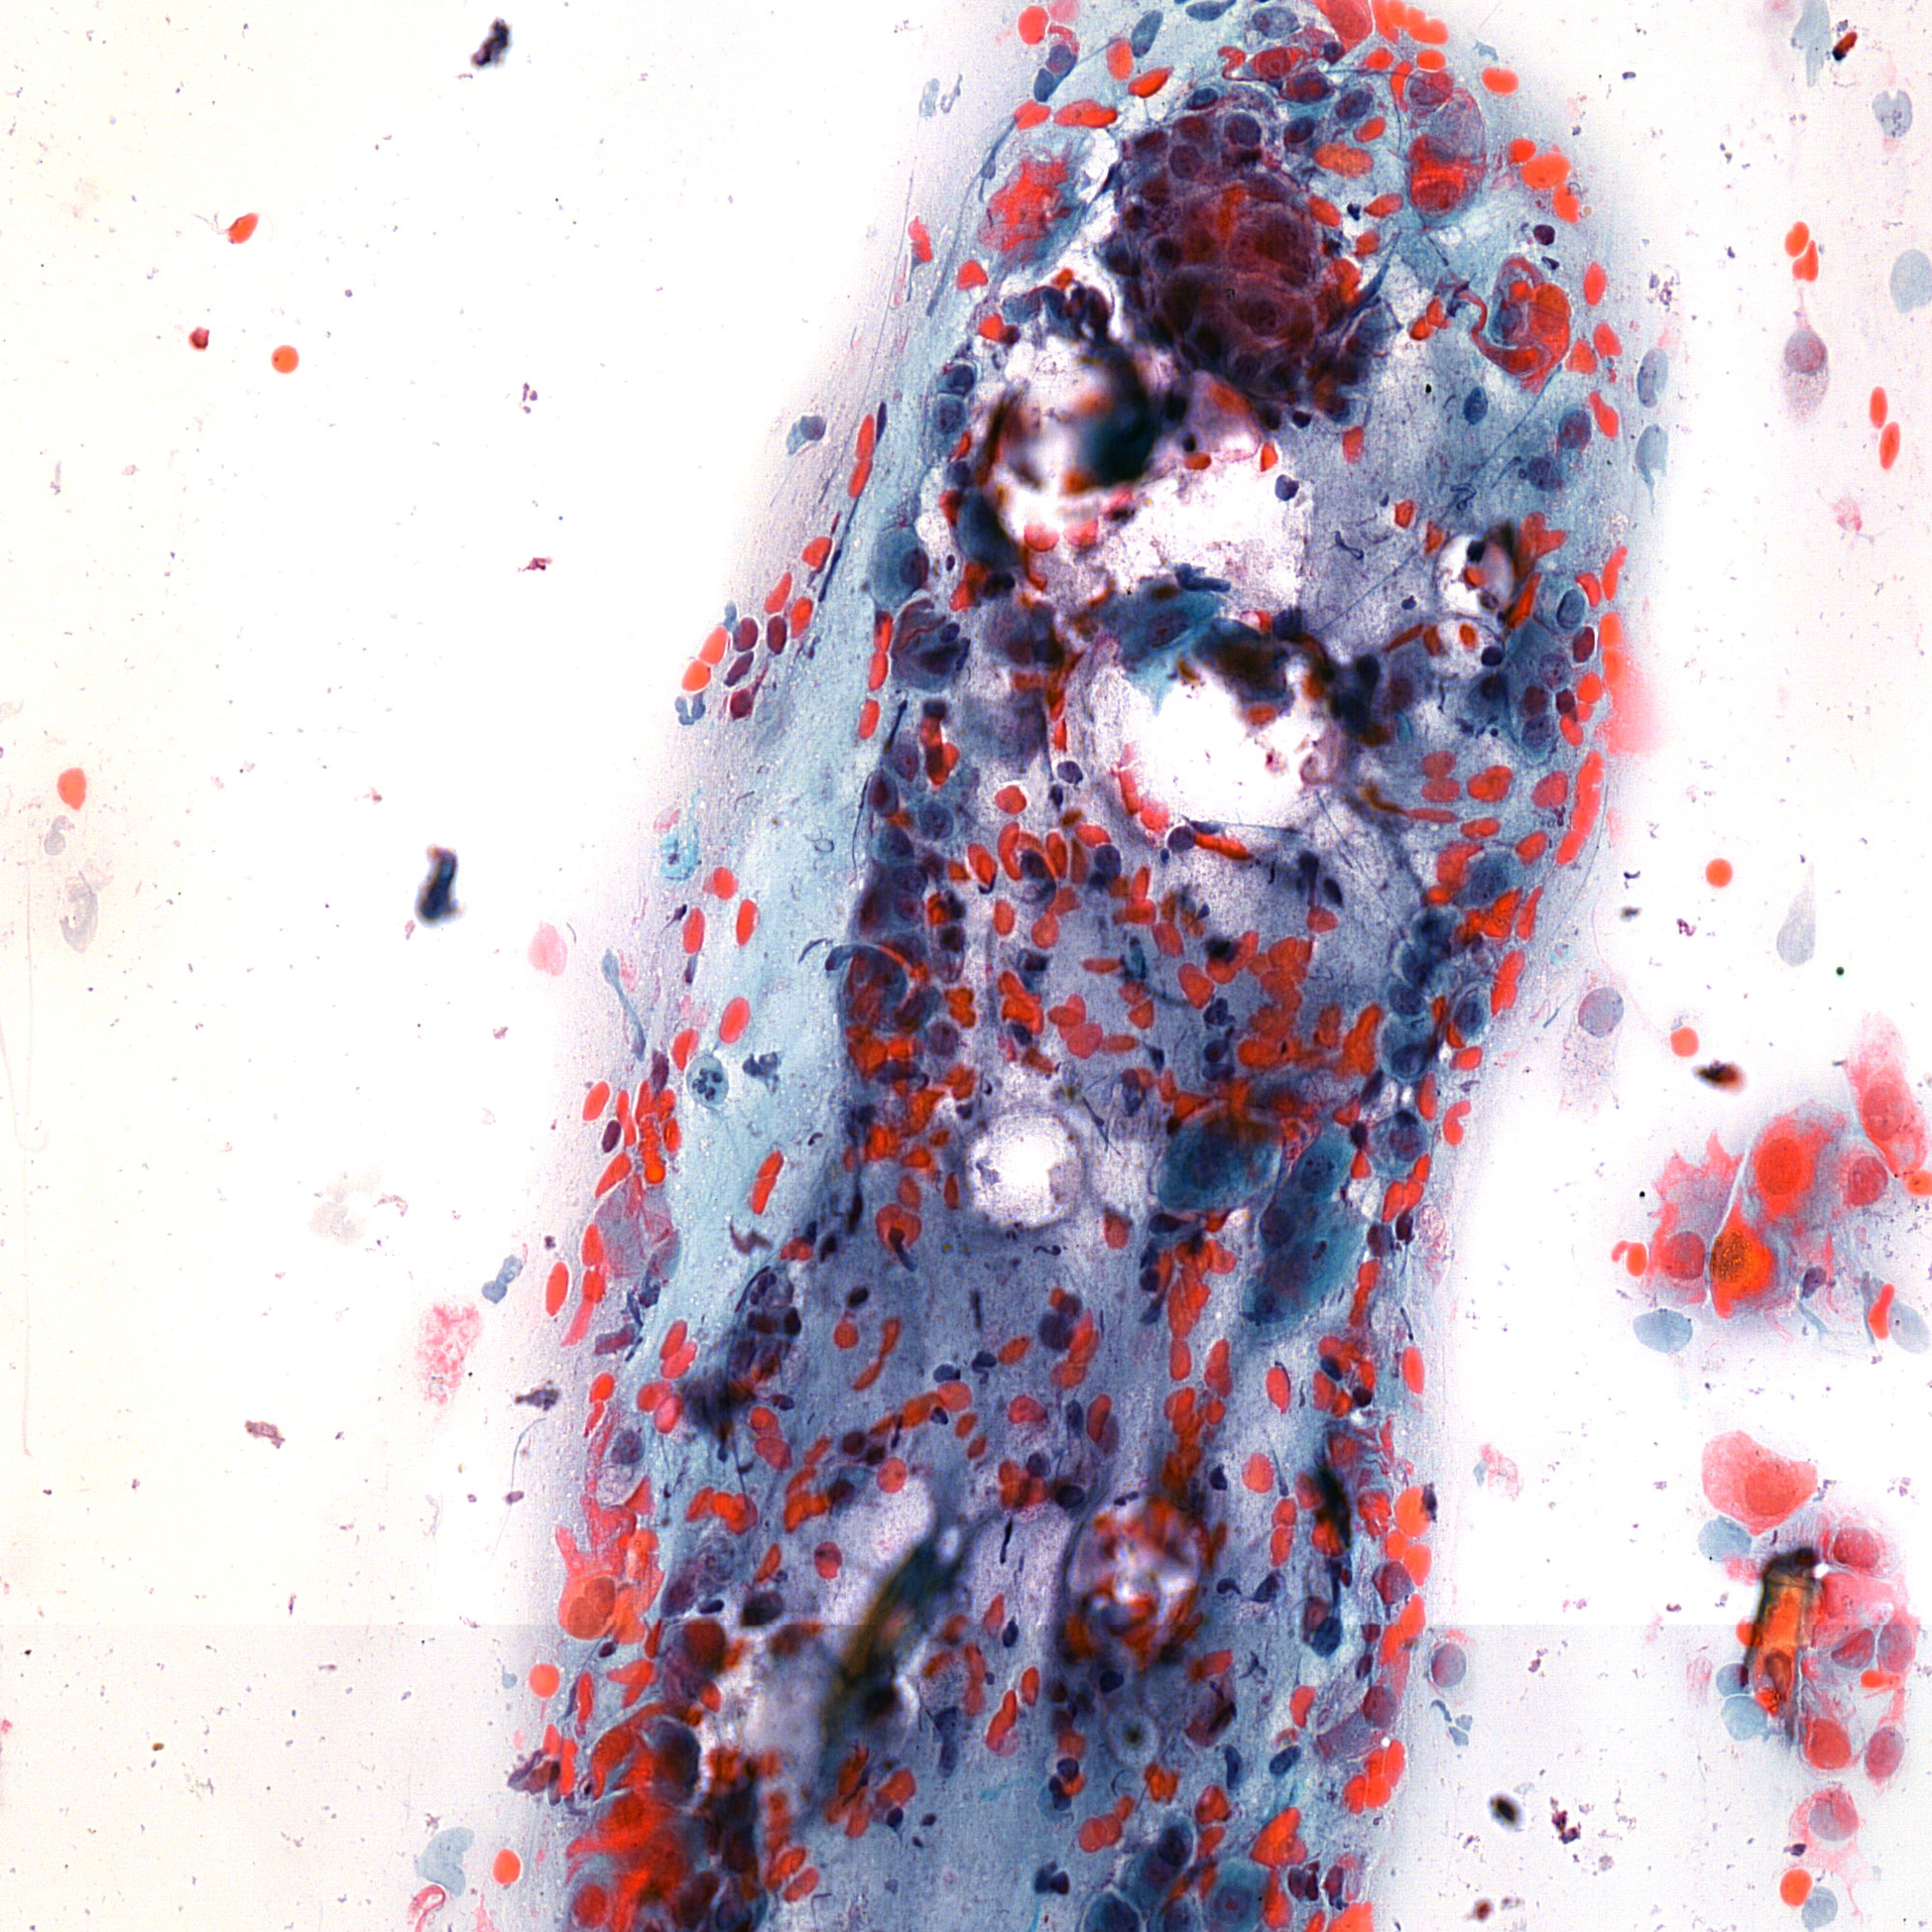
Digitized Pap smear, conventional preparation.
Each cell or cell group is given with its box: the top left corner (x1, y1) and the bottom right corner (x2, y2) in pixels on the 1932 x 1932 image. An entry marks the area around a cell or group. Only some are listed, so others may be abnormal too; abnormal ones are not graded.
- x1=1223, y1=0, x2=1554, y2=172: abnormal cells (epithelial cell abnormality)
- x1=1818, y1=1076, x2=1932, y2=1281: abnormal cells (epithelial cell abnormality)
- x1=1577, y1=1060, x2=1915, y2=1407: abnormal cells (epithelial cell abnormality)
- x1=1611, y1=1355, x2=1931, y2=1710: abnormal cells (epithelial cell abnormality)